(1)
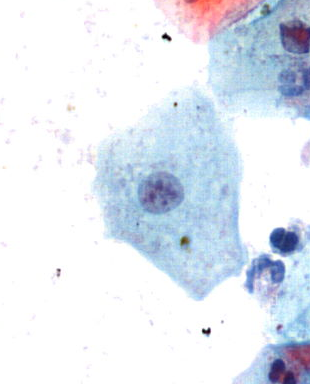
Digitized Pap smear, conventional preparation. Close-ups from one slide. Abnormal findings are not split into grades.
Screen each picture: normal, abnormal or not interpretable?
No epithelial abnormality (NILM).
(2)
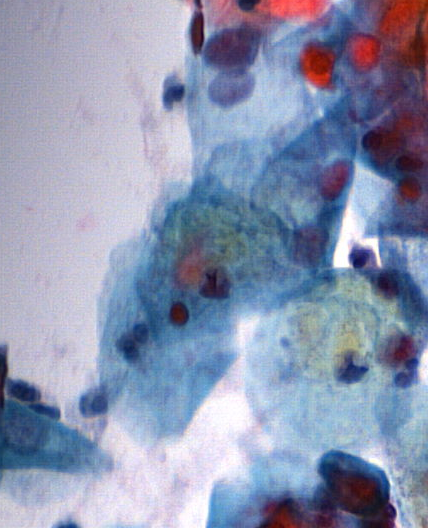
Seen here: no epithelial abnormality (NILM).
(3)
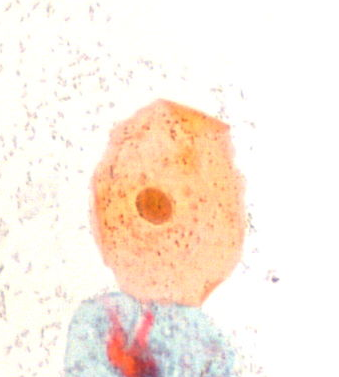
Classified as no epithelial abnormality (NILM).
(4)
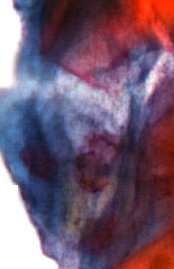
No epithelial abnormality (NILM).